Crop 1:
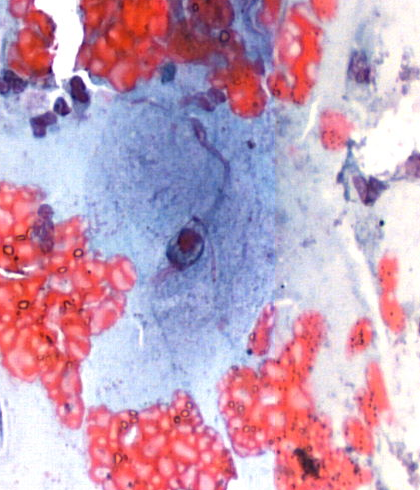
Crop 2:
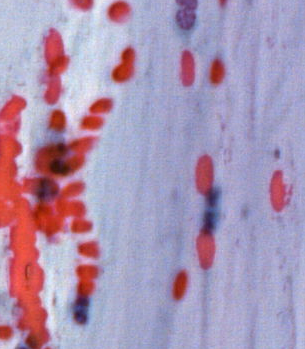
Papanicolaou-stained cervical smear.
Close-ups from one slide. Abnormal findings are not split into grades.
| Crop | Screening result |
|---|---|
| 1 | not suitable for evaluation |
| 2 | not suitable for evaluation |